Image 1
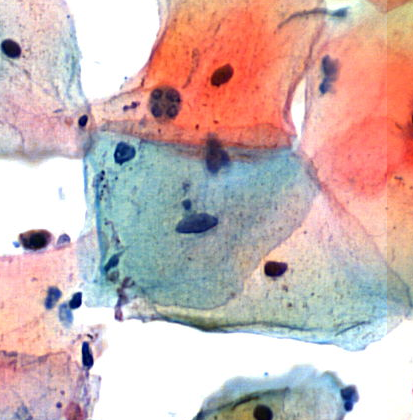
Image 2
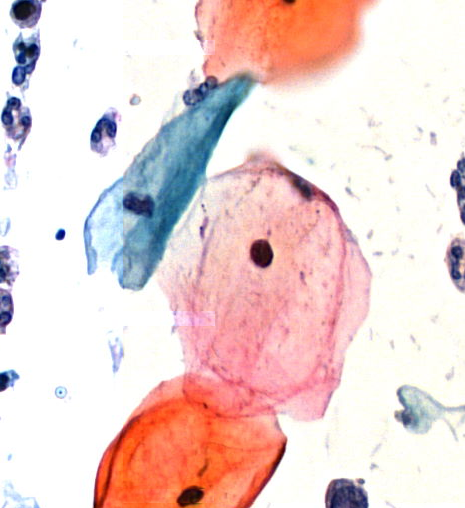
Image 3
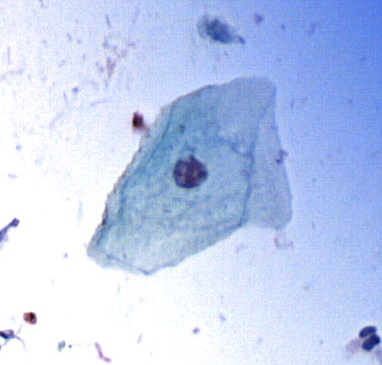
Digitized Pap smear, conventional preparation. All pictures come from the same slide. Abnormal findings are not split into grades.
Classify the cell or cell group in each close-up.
Image 1: negative for intraepithelial lesion or malignancy (NILM)
Image 2: negative for intraepithelial lesion or malignancy (NILM)
Image 3: negative for intraepithelial lesion or malignancy (NILM)